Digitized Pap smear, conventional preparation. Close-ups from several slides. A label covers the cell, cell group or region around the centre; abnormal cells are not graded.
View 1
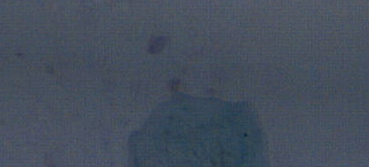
{"screening_result": "not interpretable"}
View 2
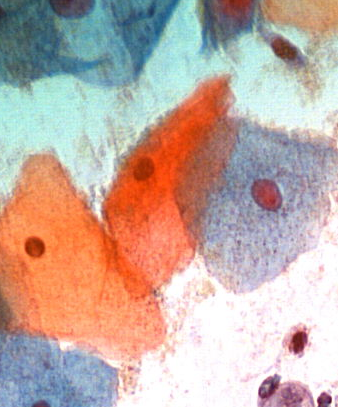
{"screening_result": "normal cells (NILM)"}
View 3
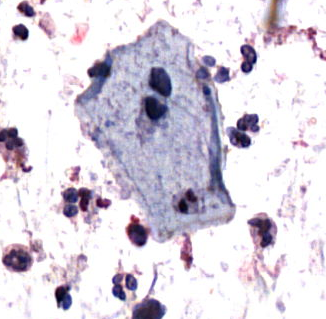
{"screening_result": "normal cells (NILM)"}
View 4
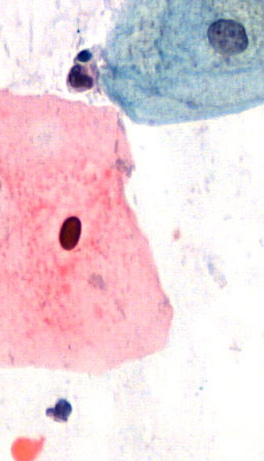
{"screening_result": "normal cells (NILM)"}
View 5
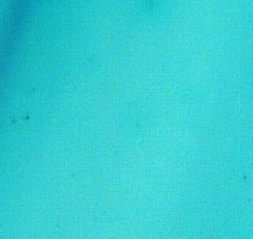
{"screening_result": "not interpretable"}